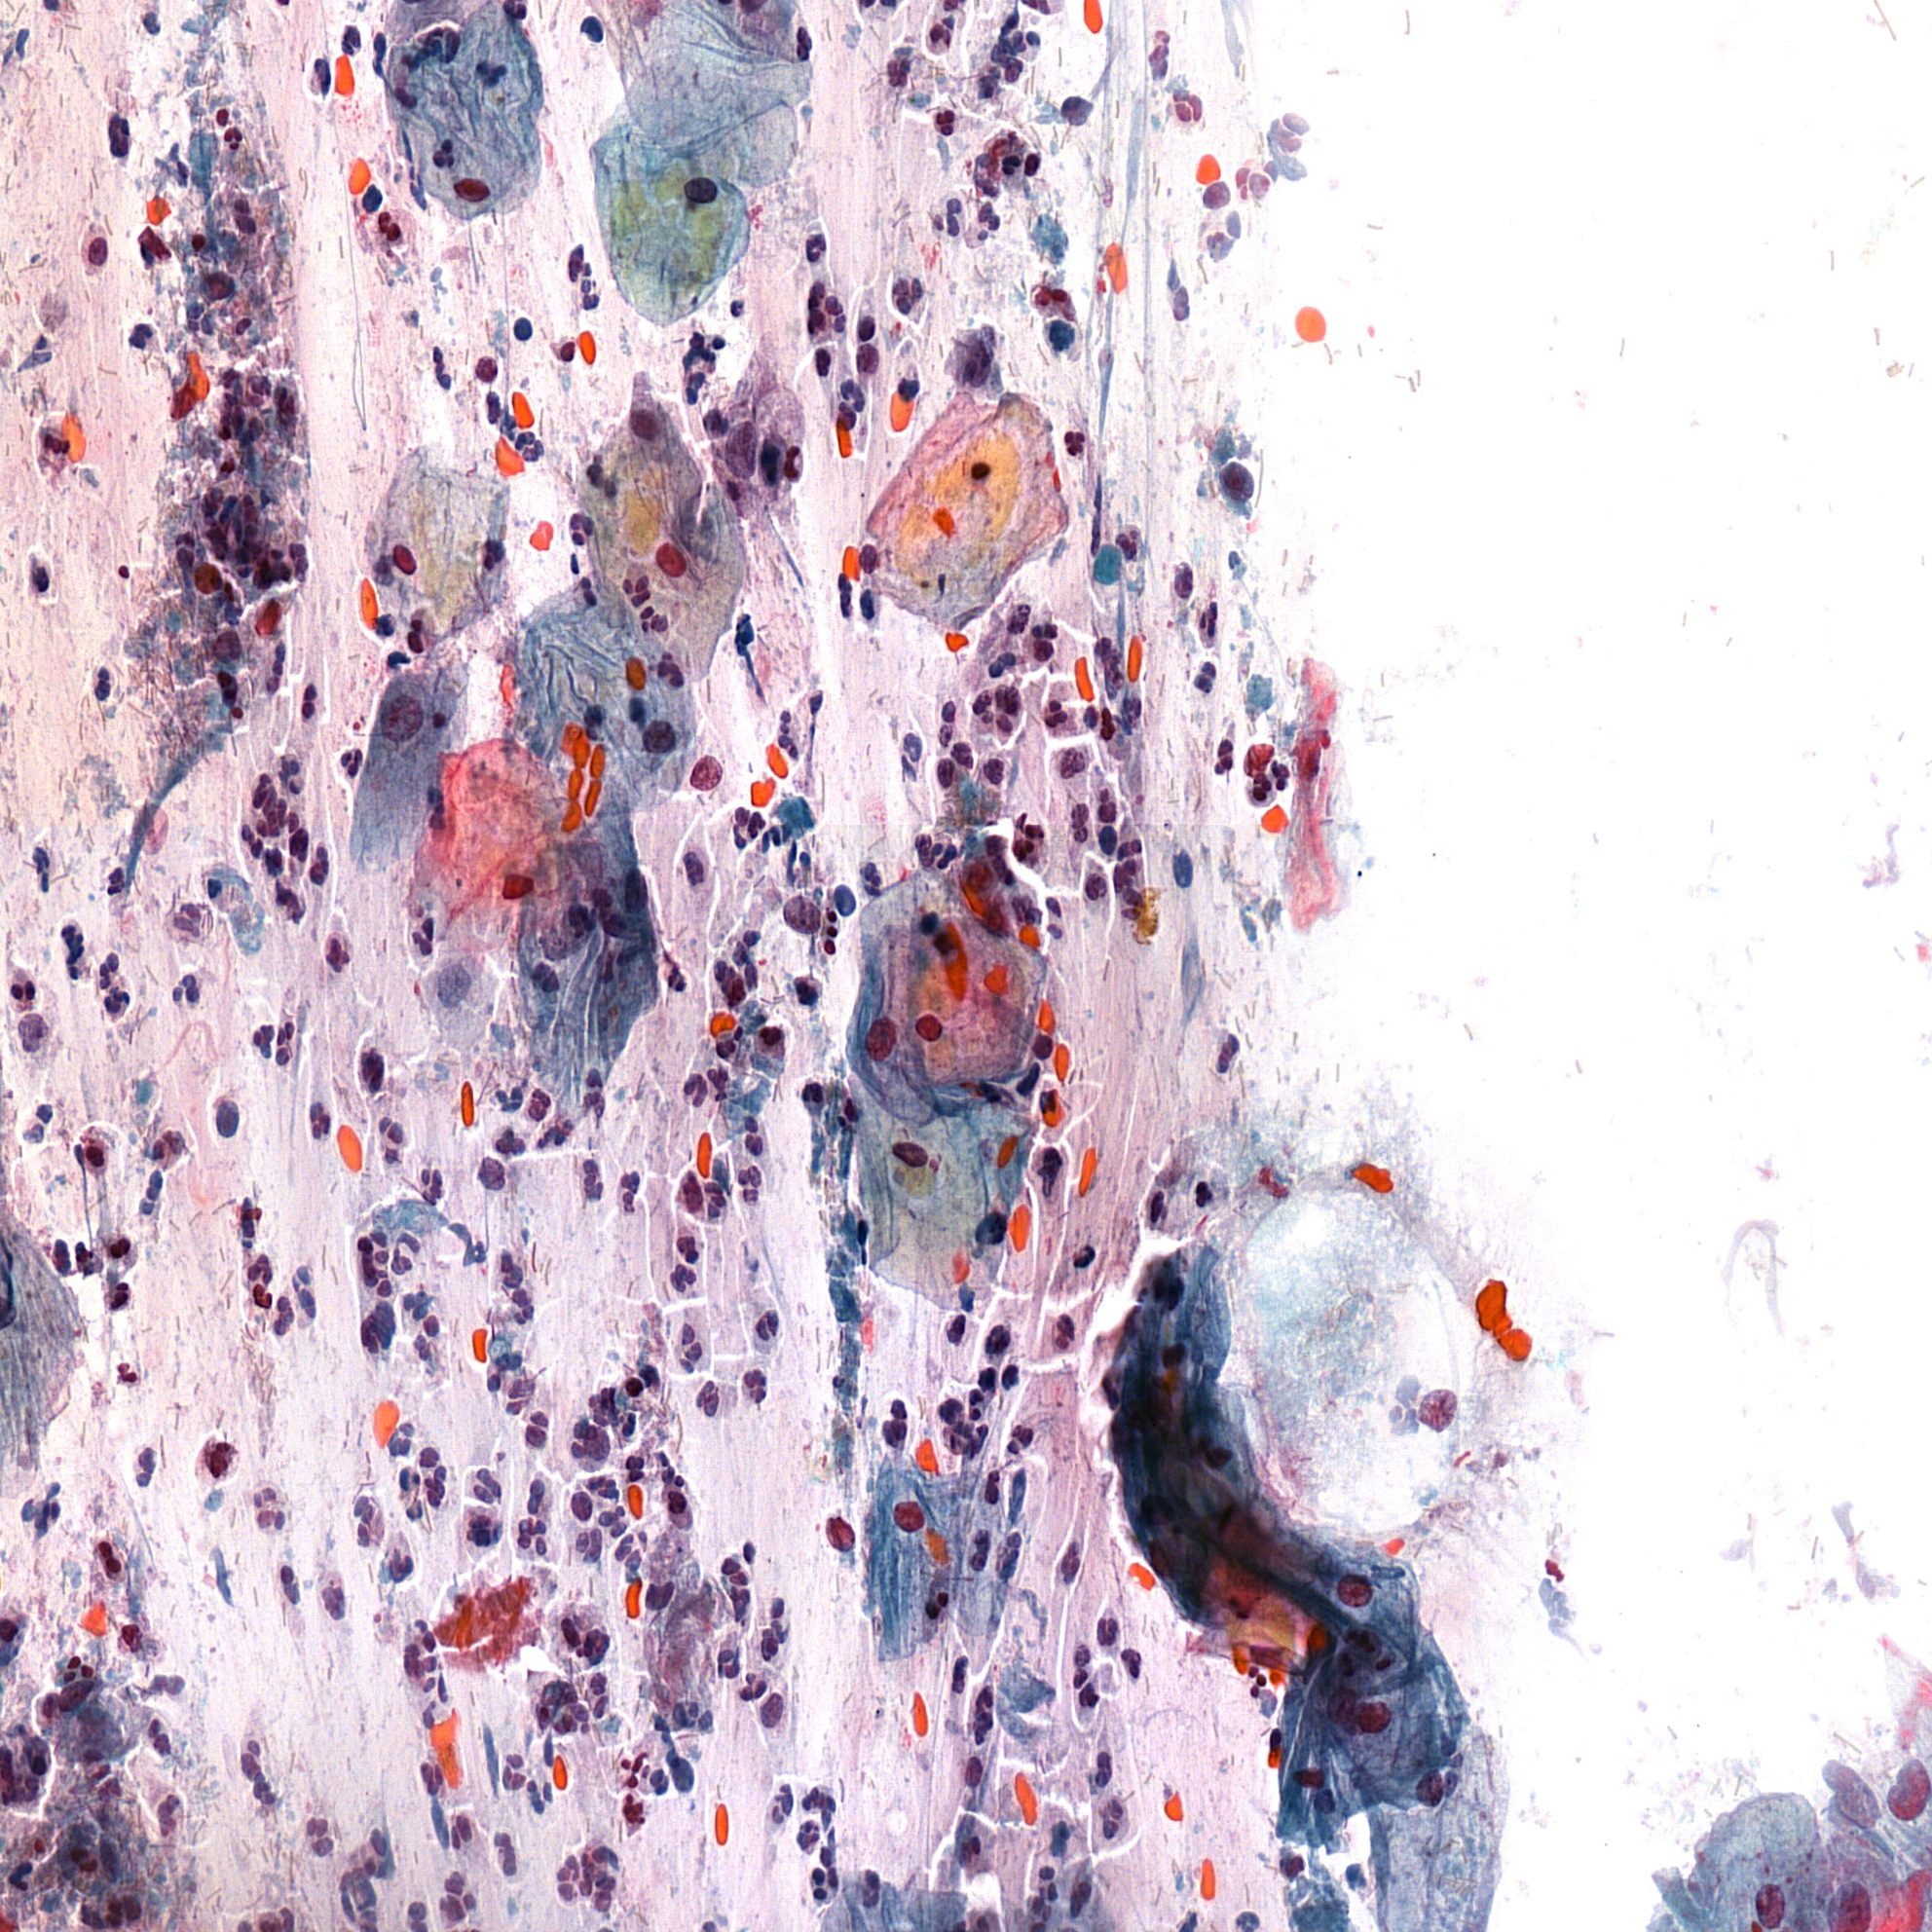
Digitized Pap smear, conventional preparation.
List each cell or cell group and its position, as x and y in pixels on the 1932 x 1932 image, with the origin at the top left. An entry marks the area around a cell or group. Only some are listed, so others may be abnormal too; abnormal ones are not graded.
Negative for intraepithelial lesion or malignancy (NILM): x=465, y=143; x=699, y=204; x=969, y=516; x=653, y=563; x=942, y=1087; x=930, y=1556